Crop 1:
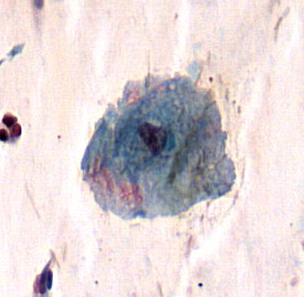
Papanicolaou-stained cervical smear.
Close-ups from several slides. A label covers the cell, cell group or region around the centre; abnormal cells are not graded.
Read as normal, NILM.
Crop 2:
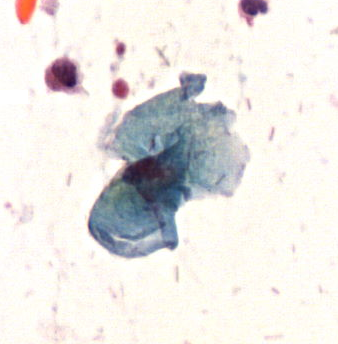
Interpretation: normal, NILM.
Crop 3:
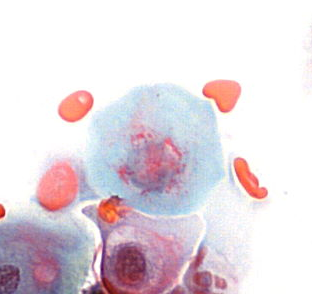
Read as epithelial cell abnormality.
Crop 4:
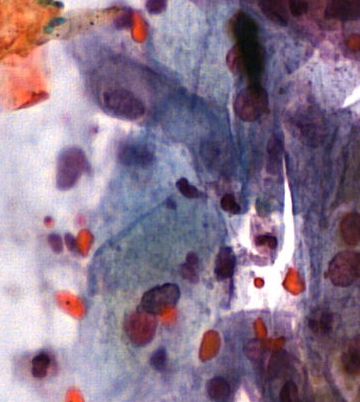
Seen here: normal, NILM.
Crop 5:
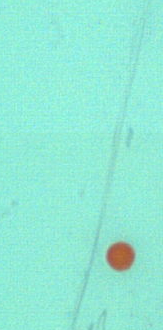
Read as not suitable for evaluation.
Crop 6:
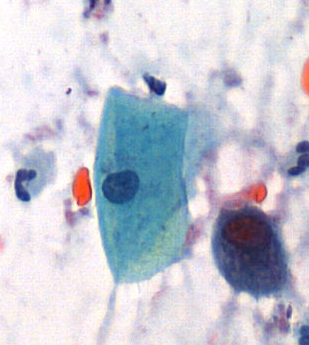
Interpretation: normal, NILM.